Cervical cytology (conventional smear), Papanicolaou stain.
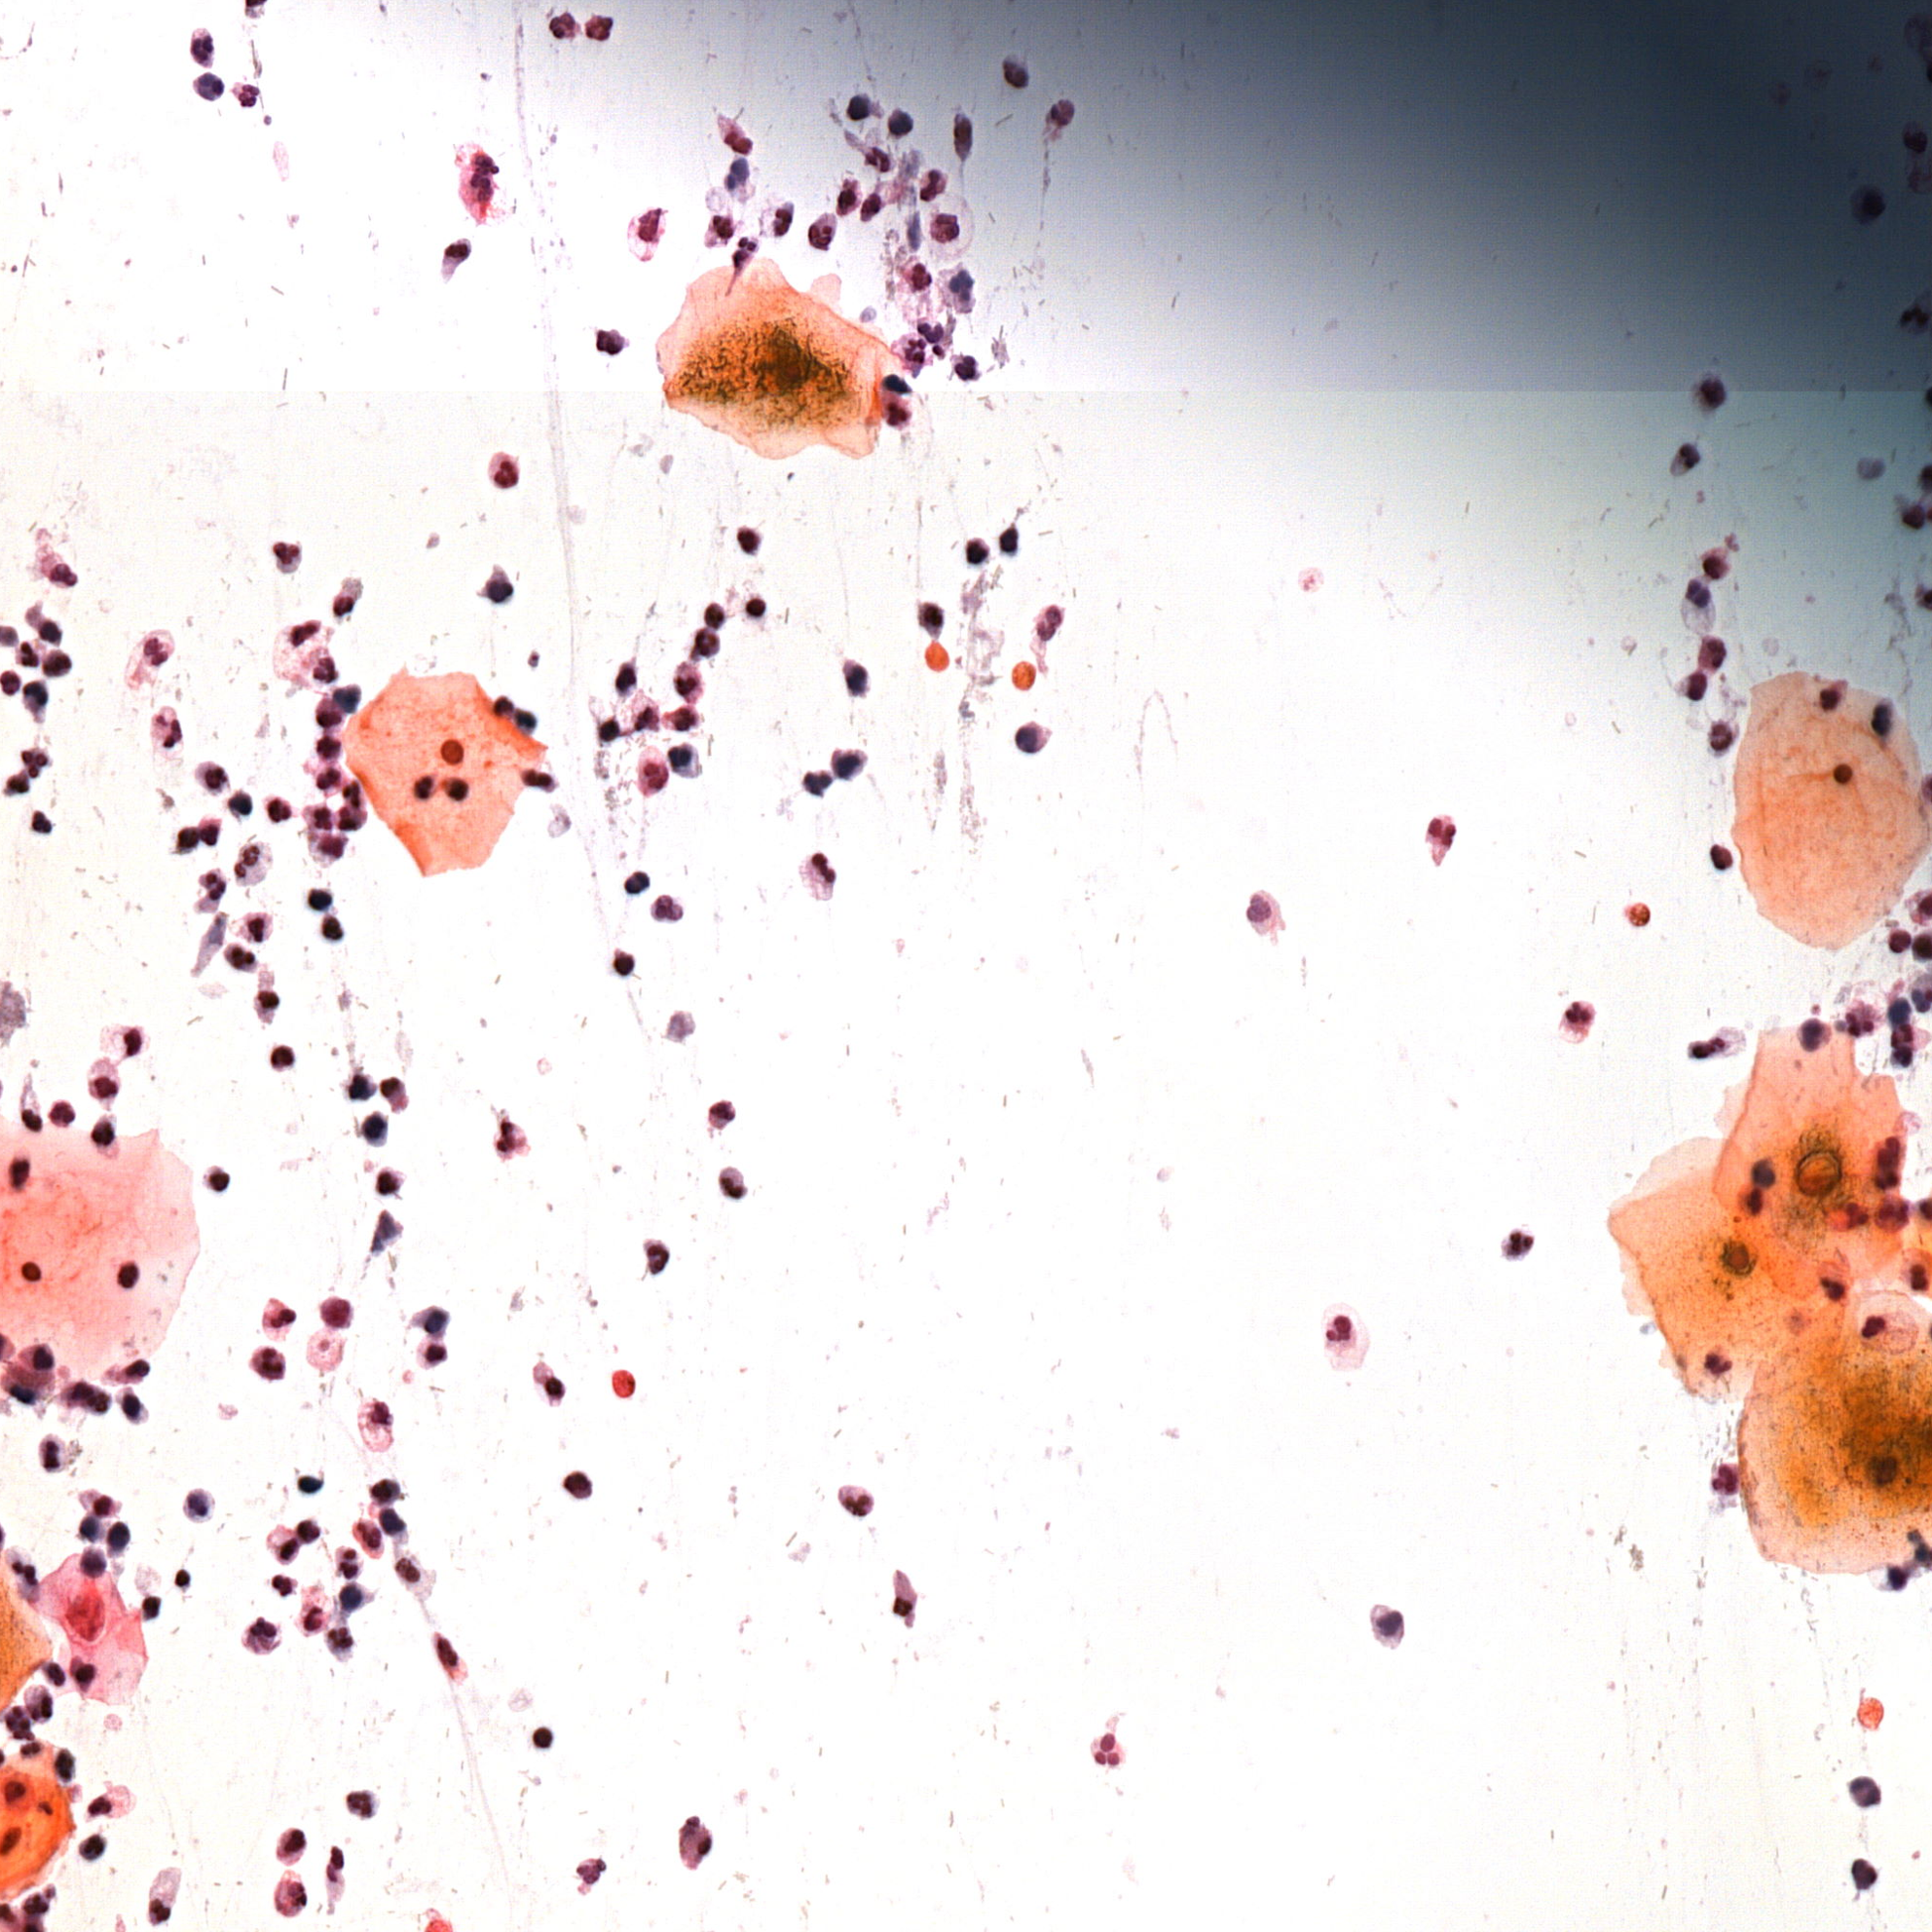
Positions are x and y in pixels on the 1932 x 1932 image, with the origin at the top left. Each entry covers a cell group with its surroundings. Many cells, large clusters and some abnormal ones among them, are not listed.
- x=773, y=357: normal cells (NILM)
- x=449, y=770: normal cells (NILM)
- x=1801, y=803: normal cells (NILM)
- x=131, y=1271: normal cells (NILM)
- x=38, y=1703: abnormal cells (epithelial cell abnormality)